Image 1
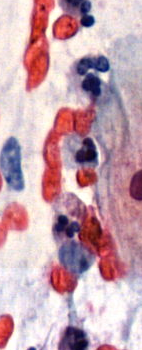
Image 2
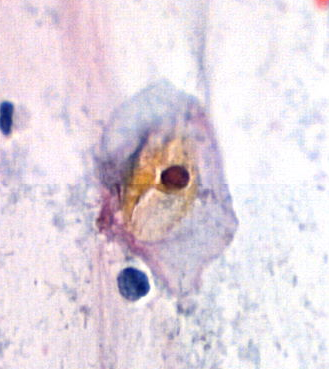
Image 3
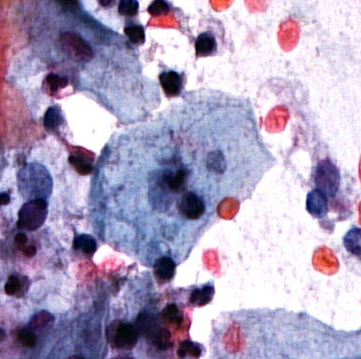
Papanicolaou-stained cervical smear.
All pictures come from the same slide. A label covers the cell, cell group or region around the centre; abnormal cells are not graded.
Image 1: not suitable for evaluation
Image 2: negative for intraepithelial lesion or malignancy (NILM)
Image 3: negative for intraepithelial lesion or malignancy (NILM)